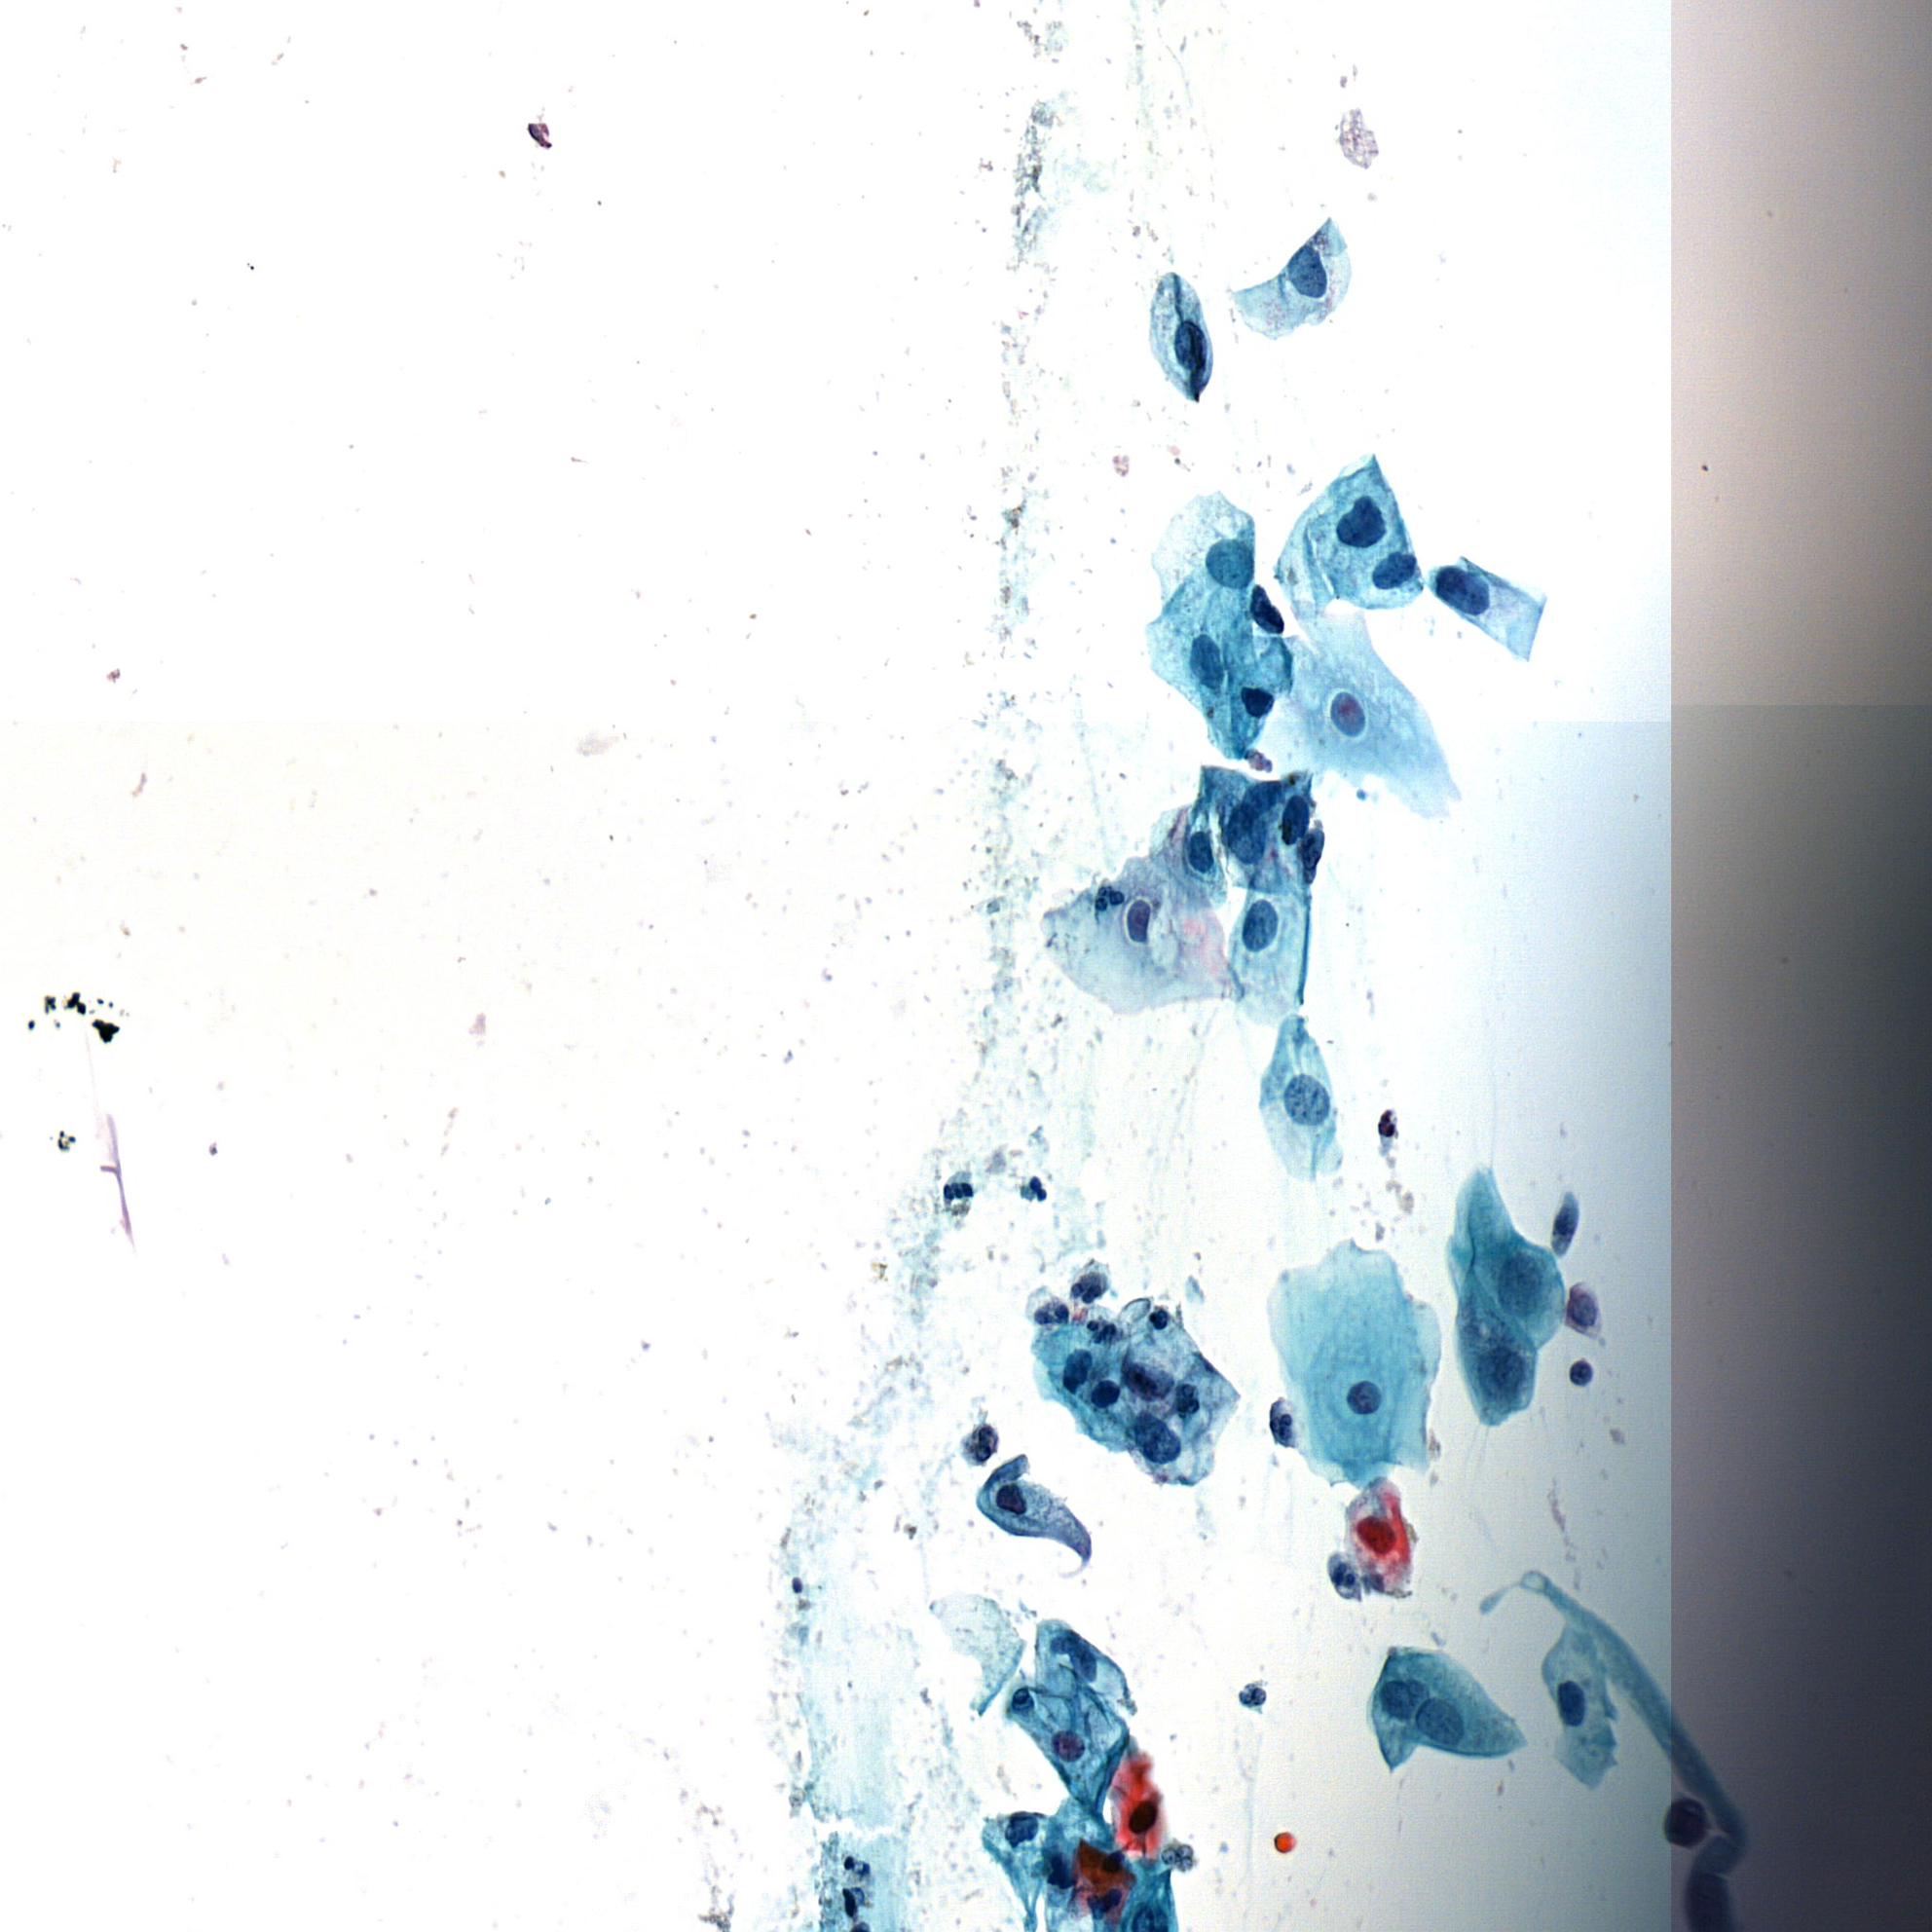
Cervical cytology (conventional smear), Papanicolaou stain.
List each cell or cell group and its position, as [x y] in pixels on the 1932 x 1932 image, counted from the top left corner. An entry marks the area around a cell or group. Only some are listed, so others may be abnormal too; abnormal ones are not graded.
Abnormal cells (epithelial cell abnormality) at [1345 540]
Abnormal cells (epithelial cell abnormality) at [1527 621]
Abnormal cells (epithelial cell abnormality) at [1300 1103]
Abnormal cells (epithelial cell abnormality) at [1504 1297]
Abnormal cells (epithelial cell abnormality) at [1353 1362]
Abnormal cells (epithelial cell abnormality) at [1133 1384]
Abnormal cells (epithelial cell abnormality) at [1445 1707]
Abnormal cells (epithelial cell abnormality) at [1063 1722]
Normal cells (NILM) at [1079 1877]